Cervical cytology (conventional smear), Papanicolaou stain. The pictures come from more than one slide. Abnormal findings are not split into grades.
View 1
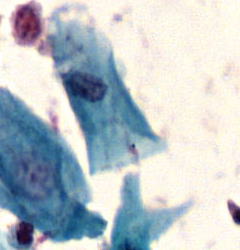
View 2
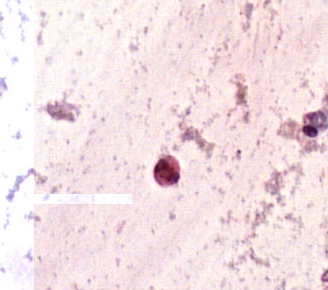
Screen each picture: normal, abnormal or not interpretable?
View 1: normal cells (NILM)
View 2: unsuitable for assessment